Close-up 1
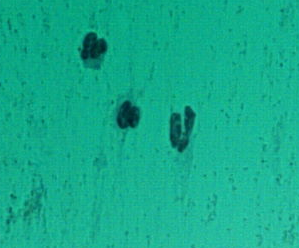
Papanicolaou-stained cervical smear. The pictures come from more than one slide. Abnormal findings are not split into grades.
Not suitable for evaluation.
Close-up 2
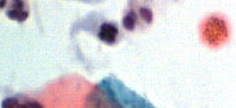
Read as not suitable for evaluation.
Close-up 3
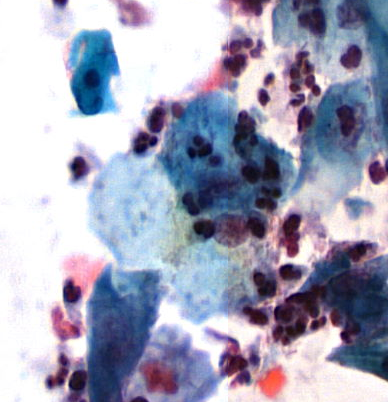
Seen here: negative for intraepithelial lesion or malignancy (NILM).
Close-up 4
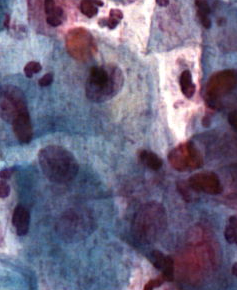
Read as abnormal epithelial cells.
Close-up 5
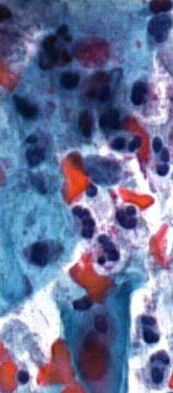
Seen here: negative for intraepithelial lesion or malignancy (NILM).
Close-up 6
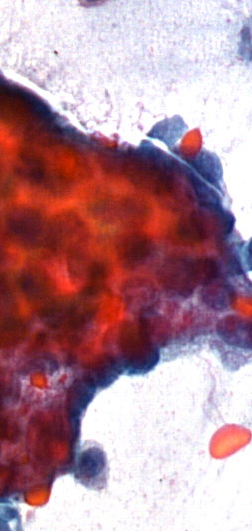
Read as abnormal epithelial cells.
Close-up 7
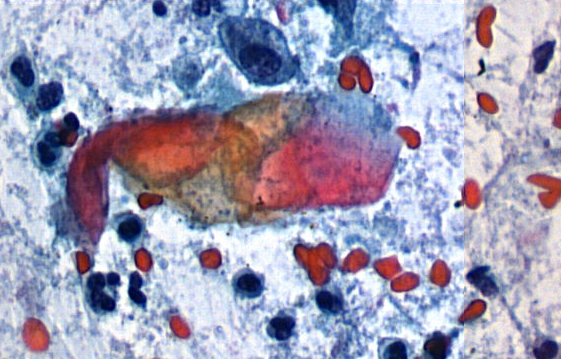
Seen here: not suitable for evaluation.
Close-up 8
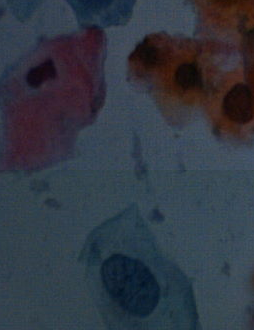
Seen here: abnormal epithelial cells.